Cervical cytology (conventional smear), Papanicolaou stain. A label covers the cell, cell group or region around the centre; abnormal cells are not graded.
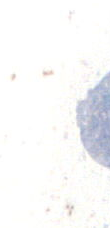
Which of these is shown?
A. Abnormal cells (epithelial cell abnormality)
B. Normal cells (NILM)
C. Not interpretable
C. Not interpretable